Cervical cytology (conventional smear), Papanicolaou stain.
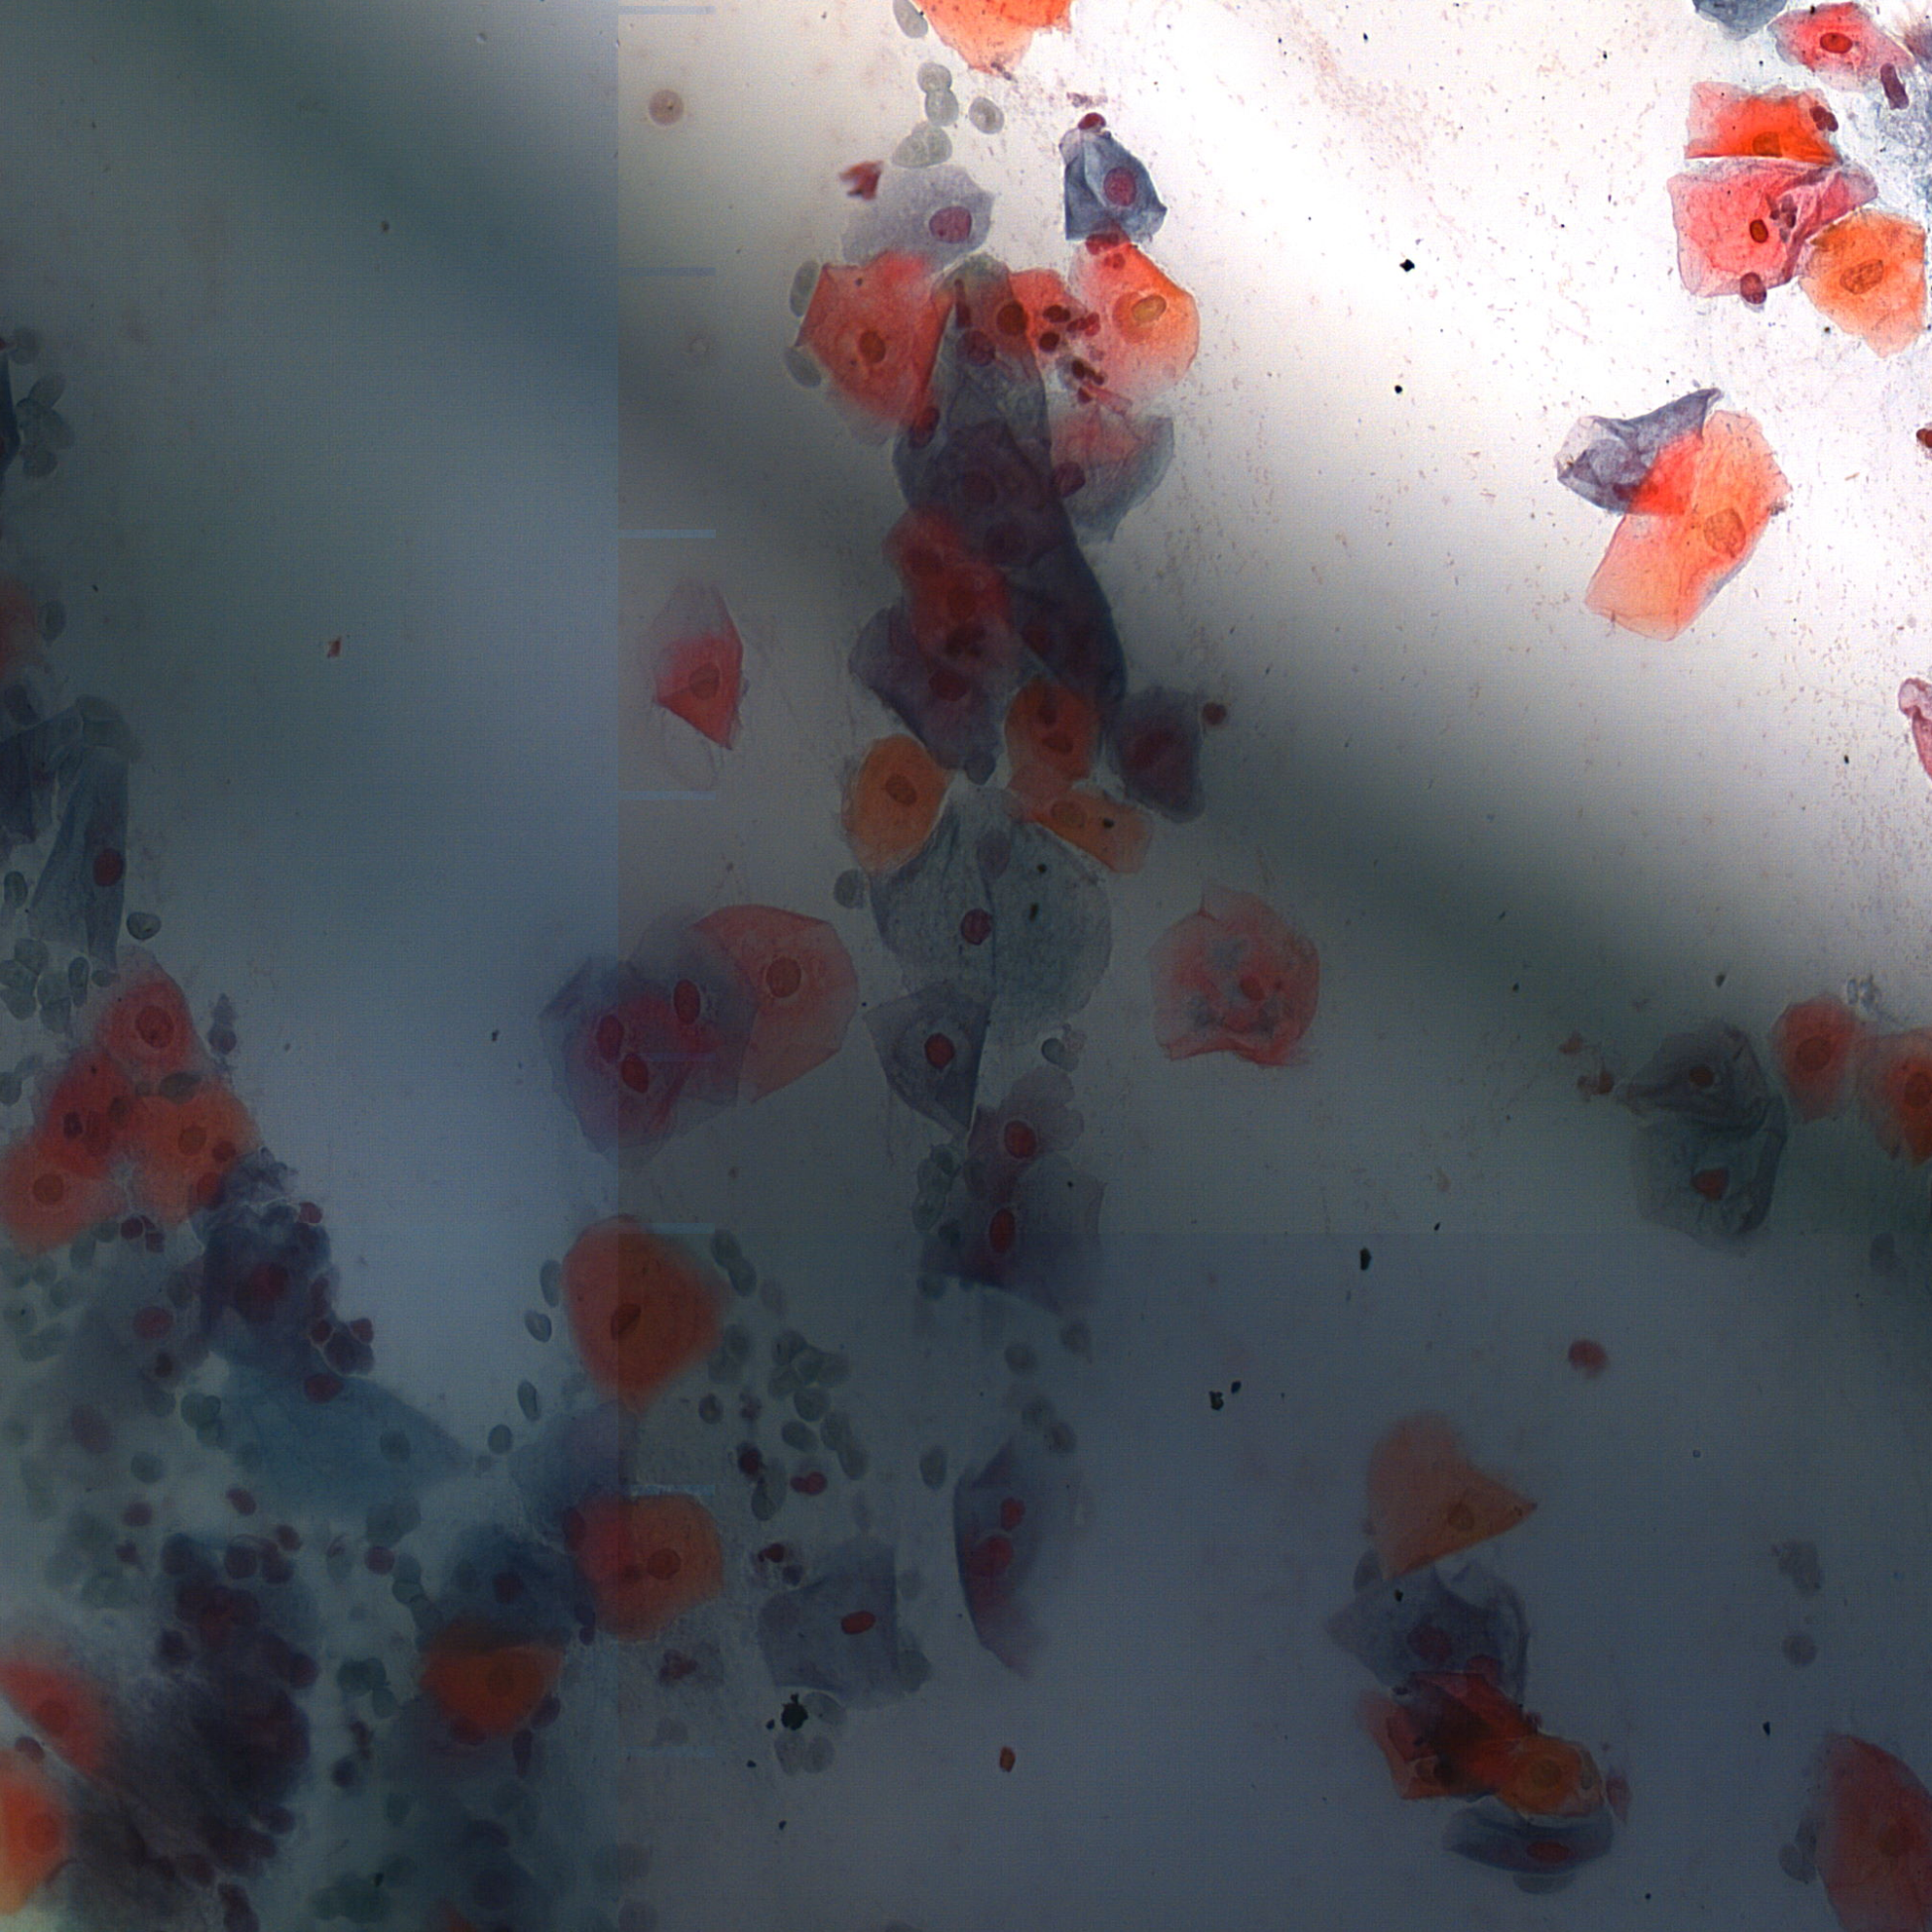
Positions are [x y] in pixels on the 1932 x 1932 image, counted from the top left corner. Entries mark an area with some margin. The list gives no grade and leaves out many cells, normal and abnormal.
- [1769 5]: normal cells (NILM)
- [1105 308]: normal cells (NILM)
- [894 353]: normal cells (NILM)
- [1690 515]: abnormal cells (epithelial cell abnormality)
- [981 838]: normal cells (NILM)
- [780 967]: normal cells (NILM)